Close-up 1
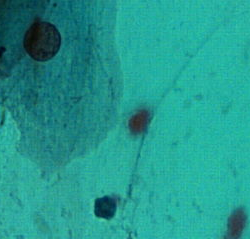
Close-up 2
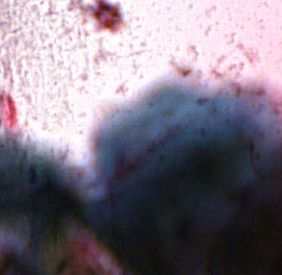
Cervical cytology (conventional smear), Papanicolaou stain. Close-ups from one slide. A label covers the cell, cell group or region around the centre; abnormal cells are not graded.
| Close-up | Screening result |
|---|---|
| 1 | not suitable for evaluation |
| 2 | not suitable for evaluation |